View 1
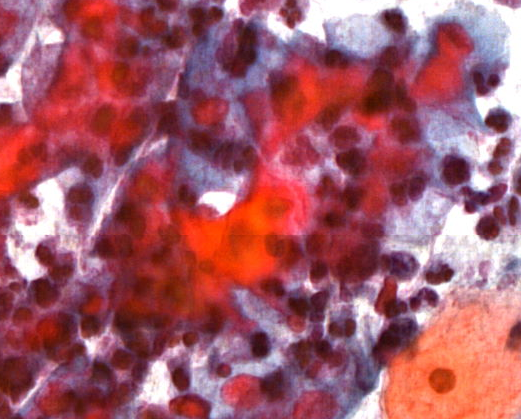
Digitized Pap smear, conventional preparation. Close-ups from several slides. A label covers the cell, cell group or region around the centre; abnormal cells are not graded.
Classified as not suitable for evaluation.
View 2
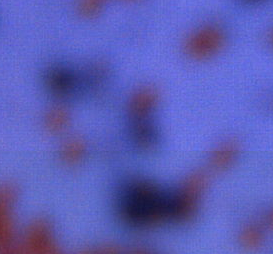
Seen here: not suitable for evaluation.
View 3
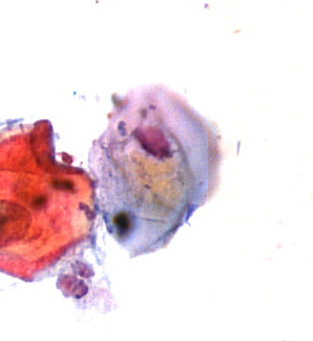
No epithelial abnormality (NILM).
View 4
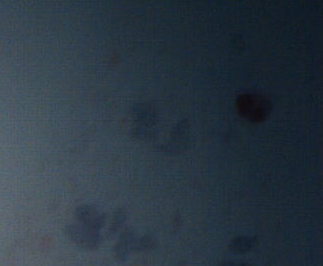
Classified as not suitable for evaluation.
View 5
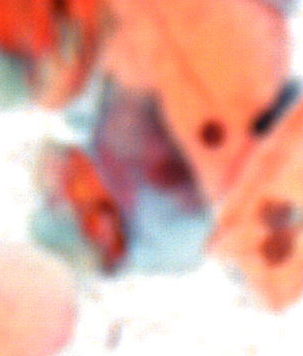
Seen here: not suitable for evaluation.
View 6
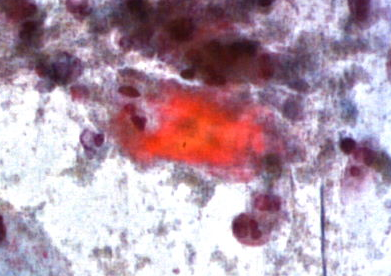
Read as not suitable for evaluation.